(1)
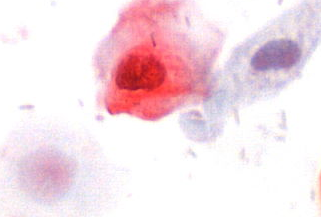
Cervical cytology (conventional smear), Papanicolaou stain.
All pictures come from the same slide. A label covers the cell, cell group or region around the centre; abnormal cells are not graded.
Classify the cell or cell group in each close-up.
Interpretation: abnormal epithelial cells.
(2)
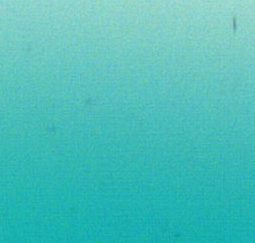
Read as unsuitable for assessment.
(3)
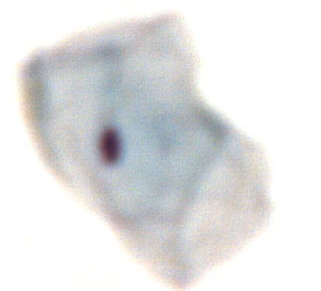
Read as unsuitable for assessment.
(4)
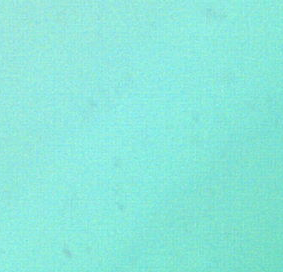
Interpretation: unsuitable for assessment.
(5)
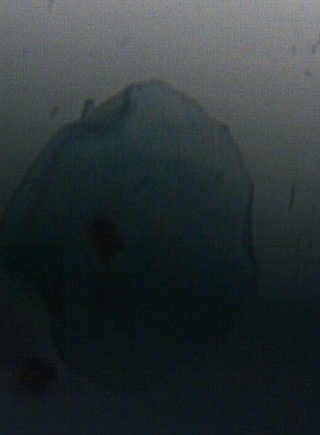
Unsuitable for assessment.
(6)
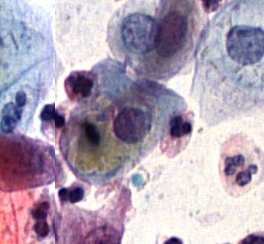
Read as abnormal epithelial cells.